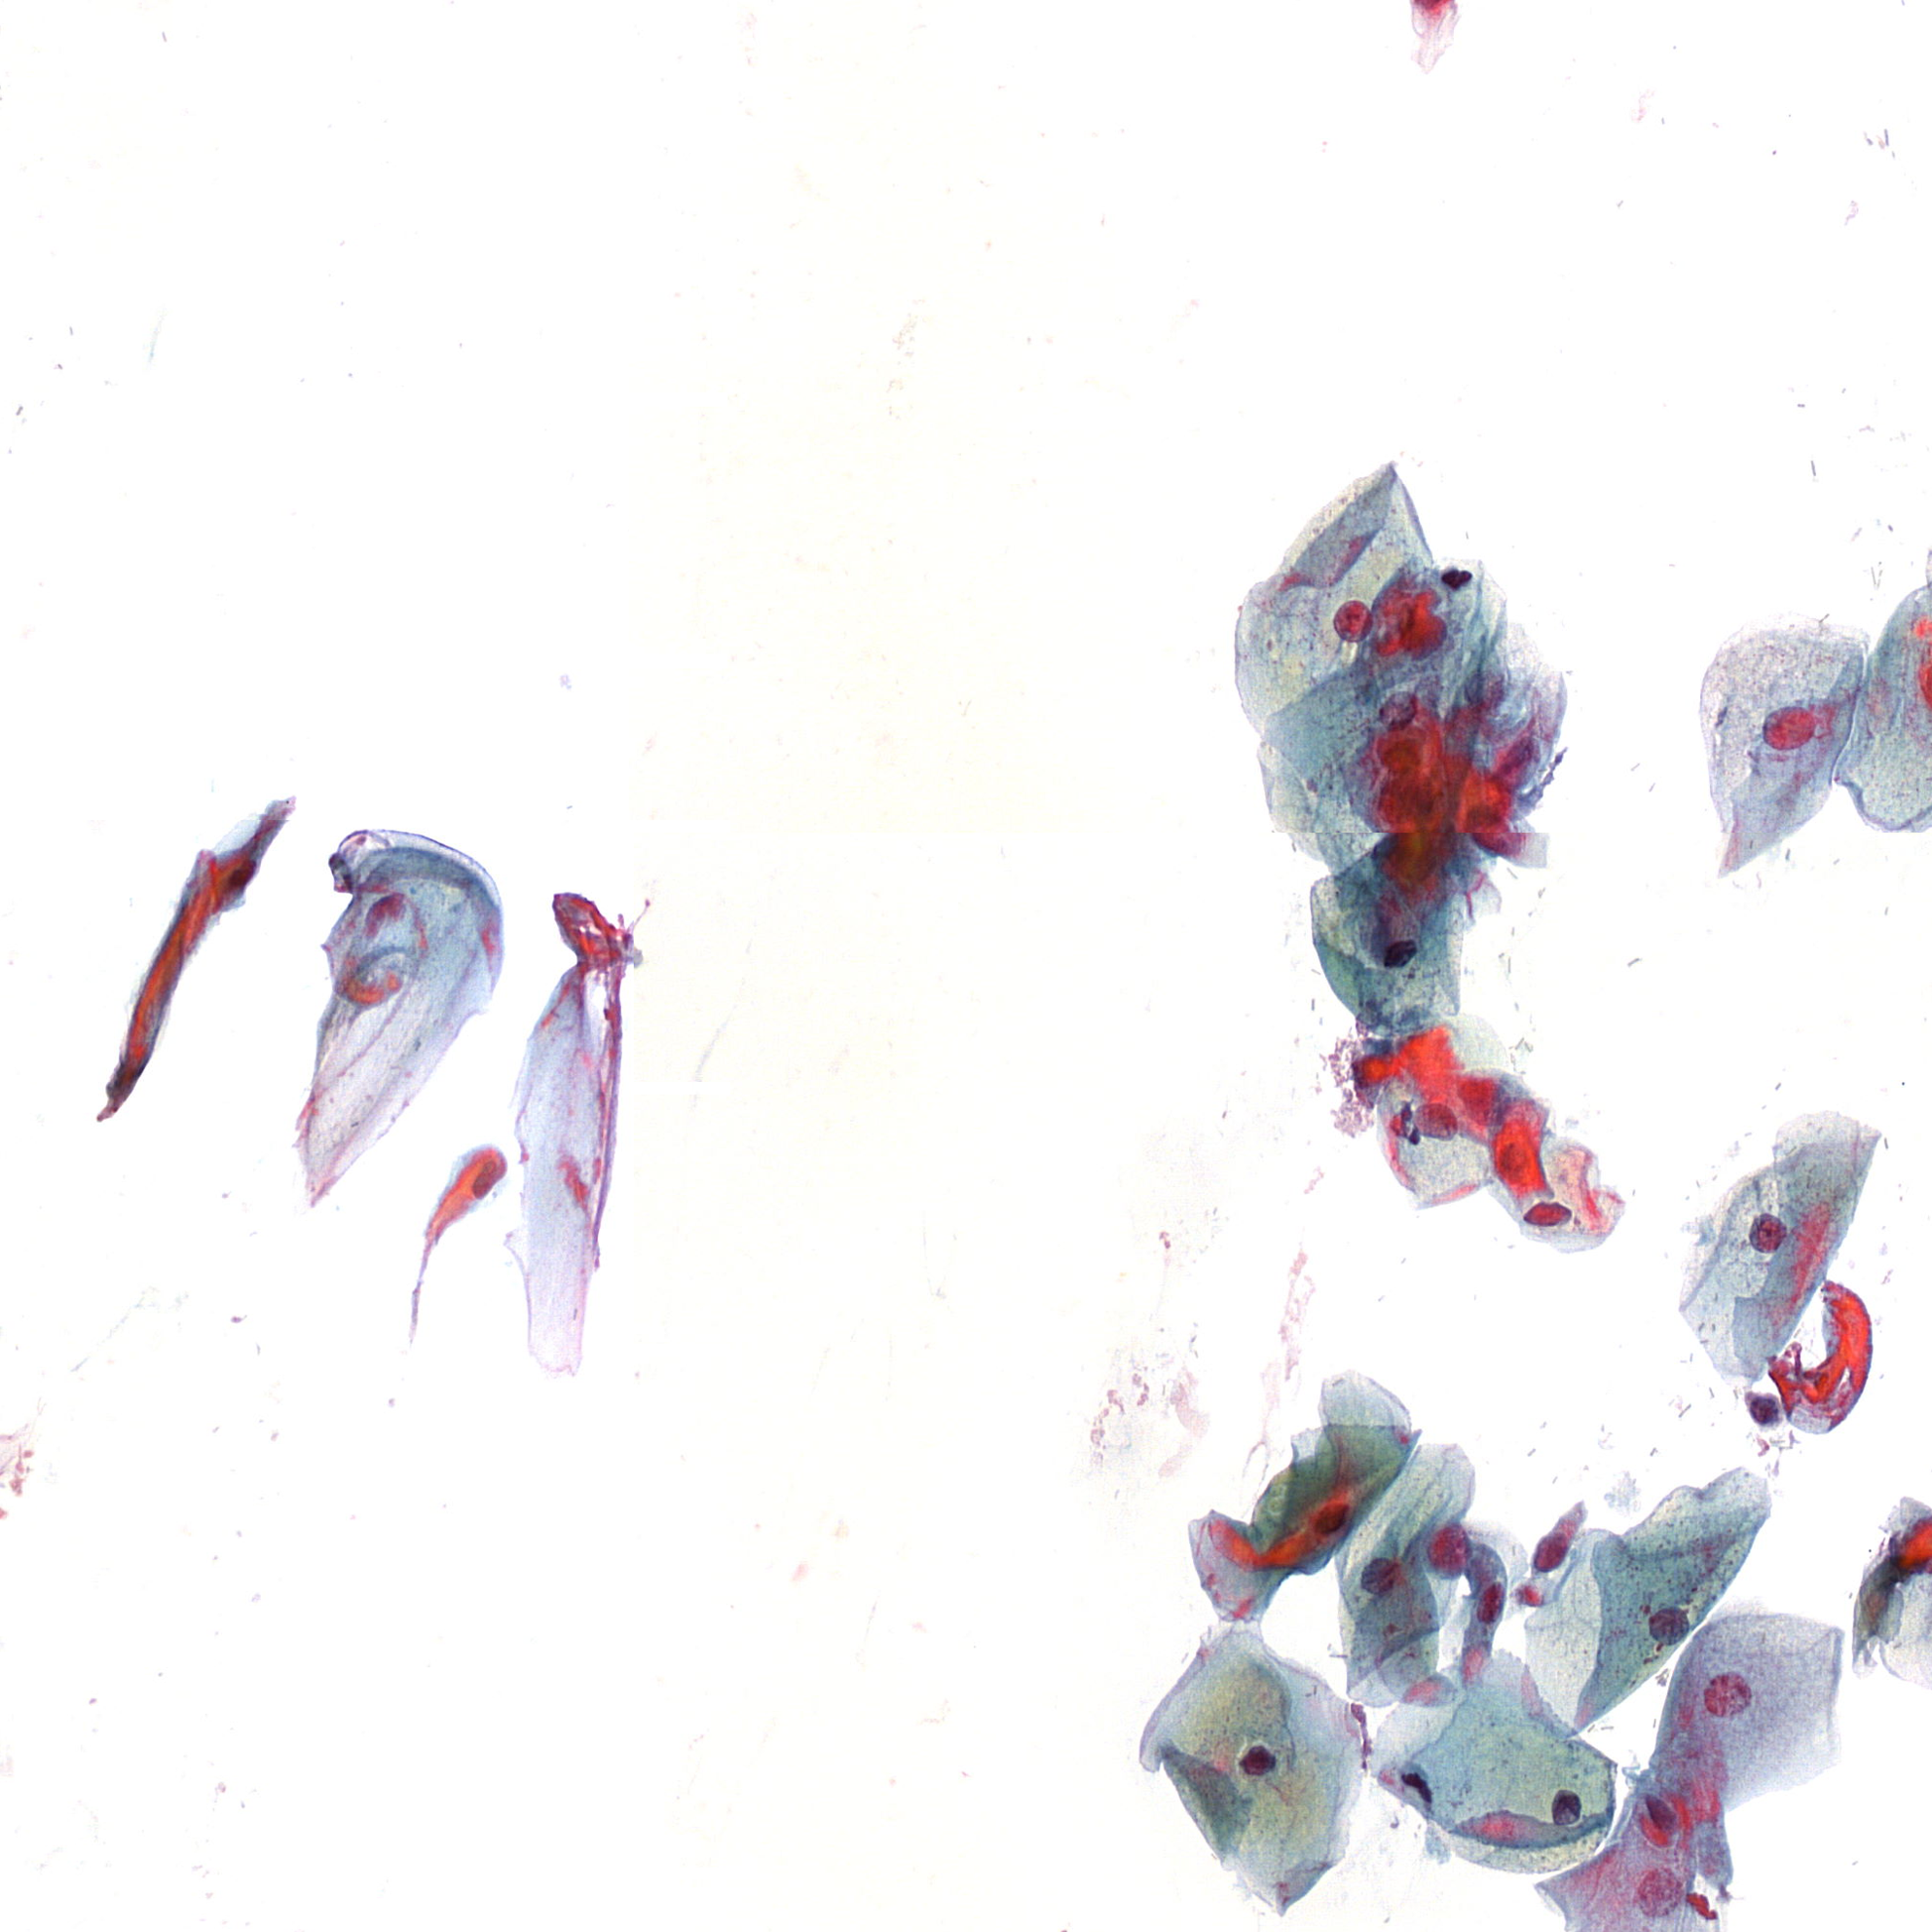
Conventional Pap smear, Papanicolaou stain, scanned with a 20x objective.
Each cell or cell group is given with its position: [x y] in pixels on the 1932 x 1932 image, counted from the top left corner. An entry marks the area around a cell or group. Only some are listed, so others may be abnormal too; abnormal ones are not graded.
Normal, NILM: [425 922]; [1655 1591]; [1748 1711]